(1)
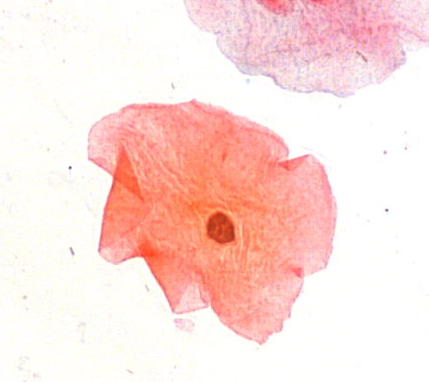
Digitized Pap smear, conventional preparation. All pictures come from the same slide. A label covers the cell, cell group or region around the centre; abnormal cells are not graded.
Screening result: no epithelial abnormality (NILM)
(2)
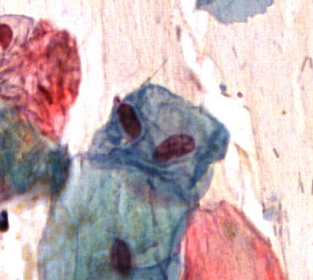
Screening result: no epithelial abnormality (NILM)
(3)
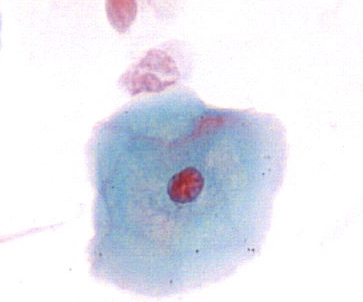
Screening result: no epithelial abnormality (NILM)